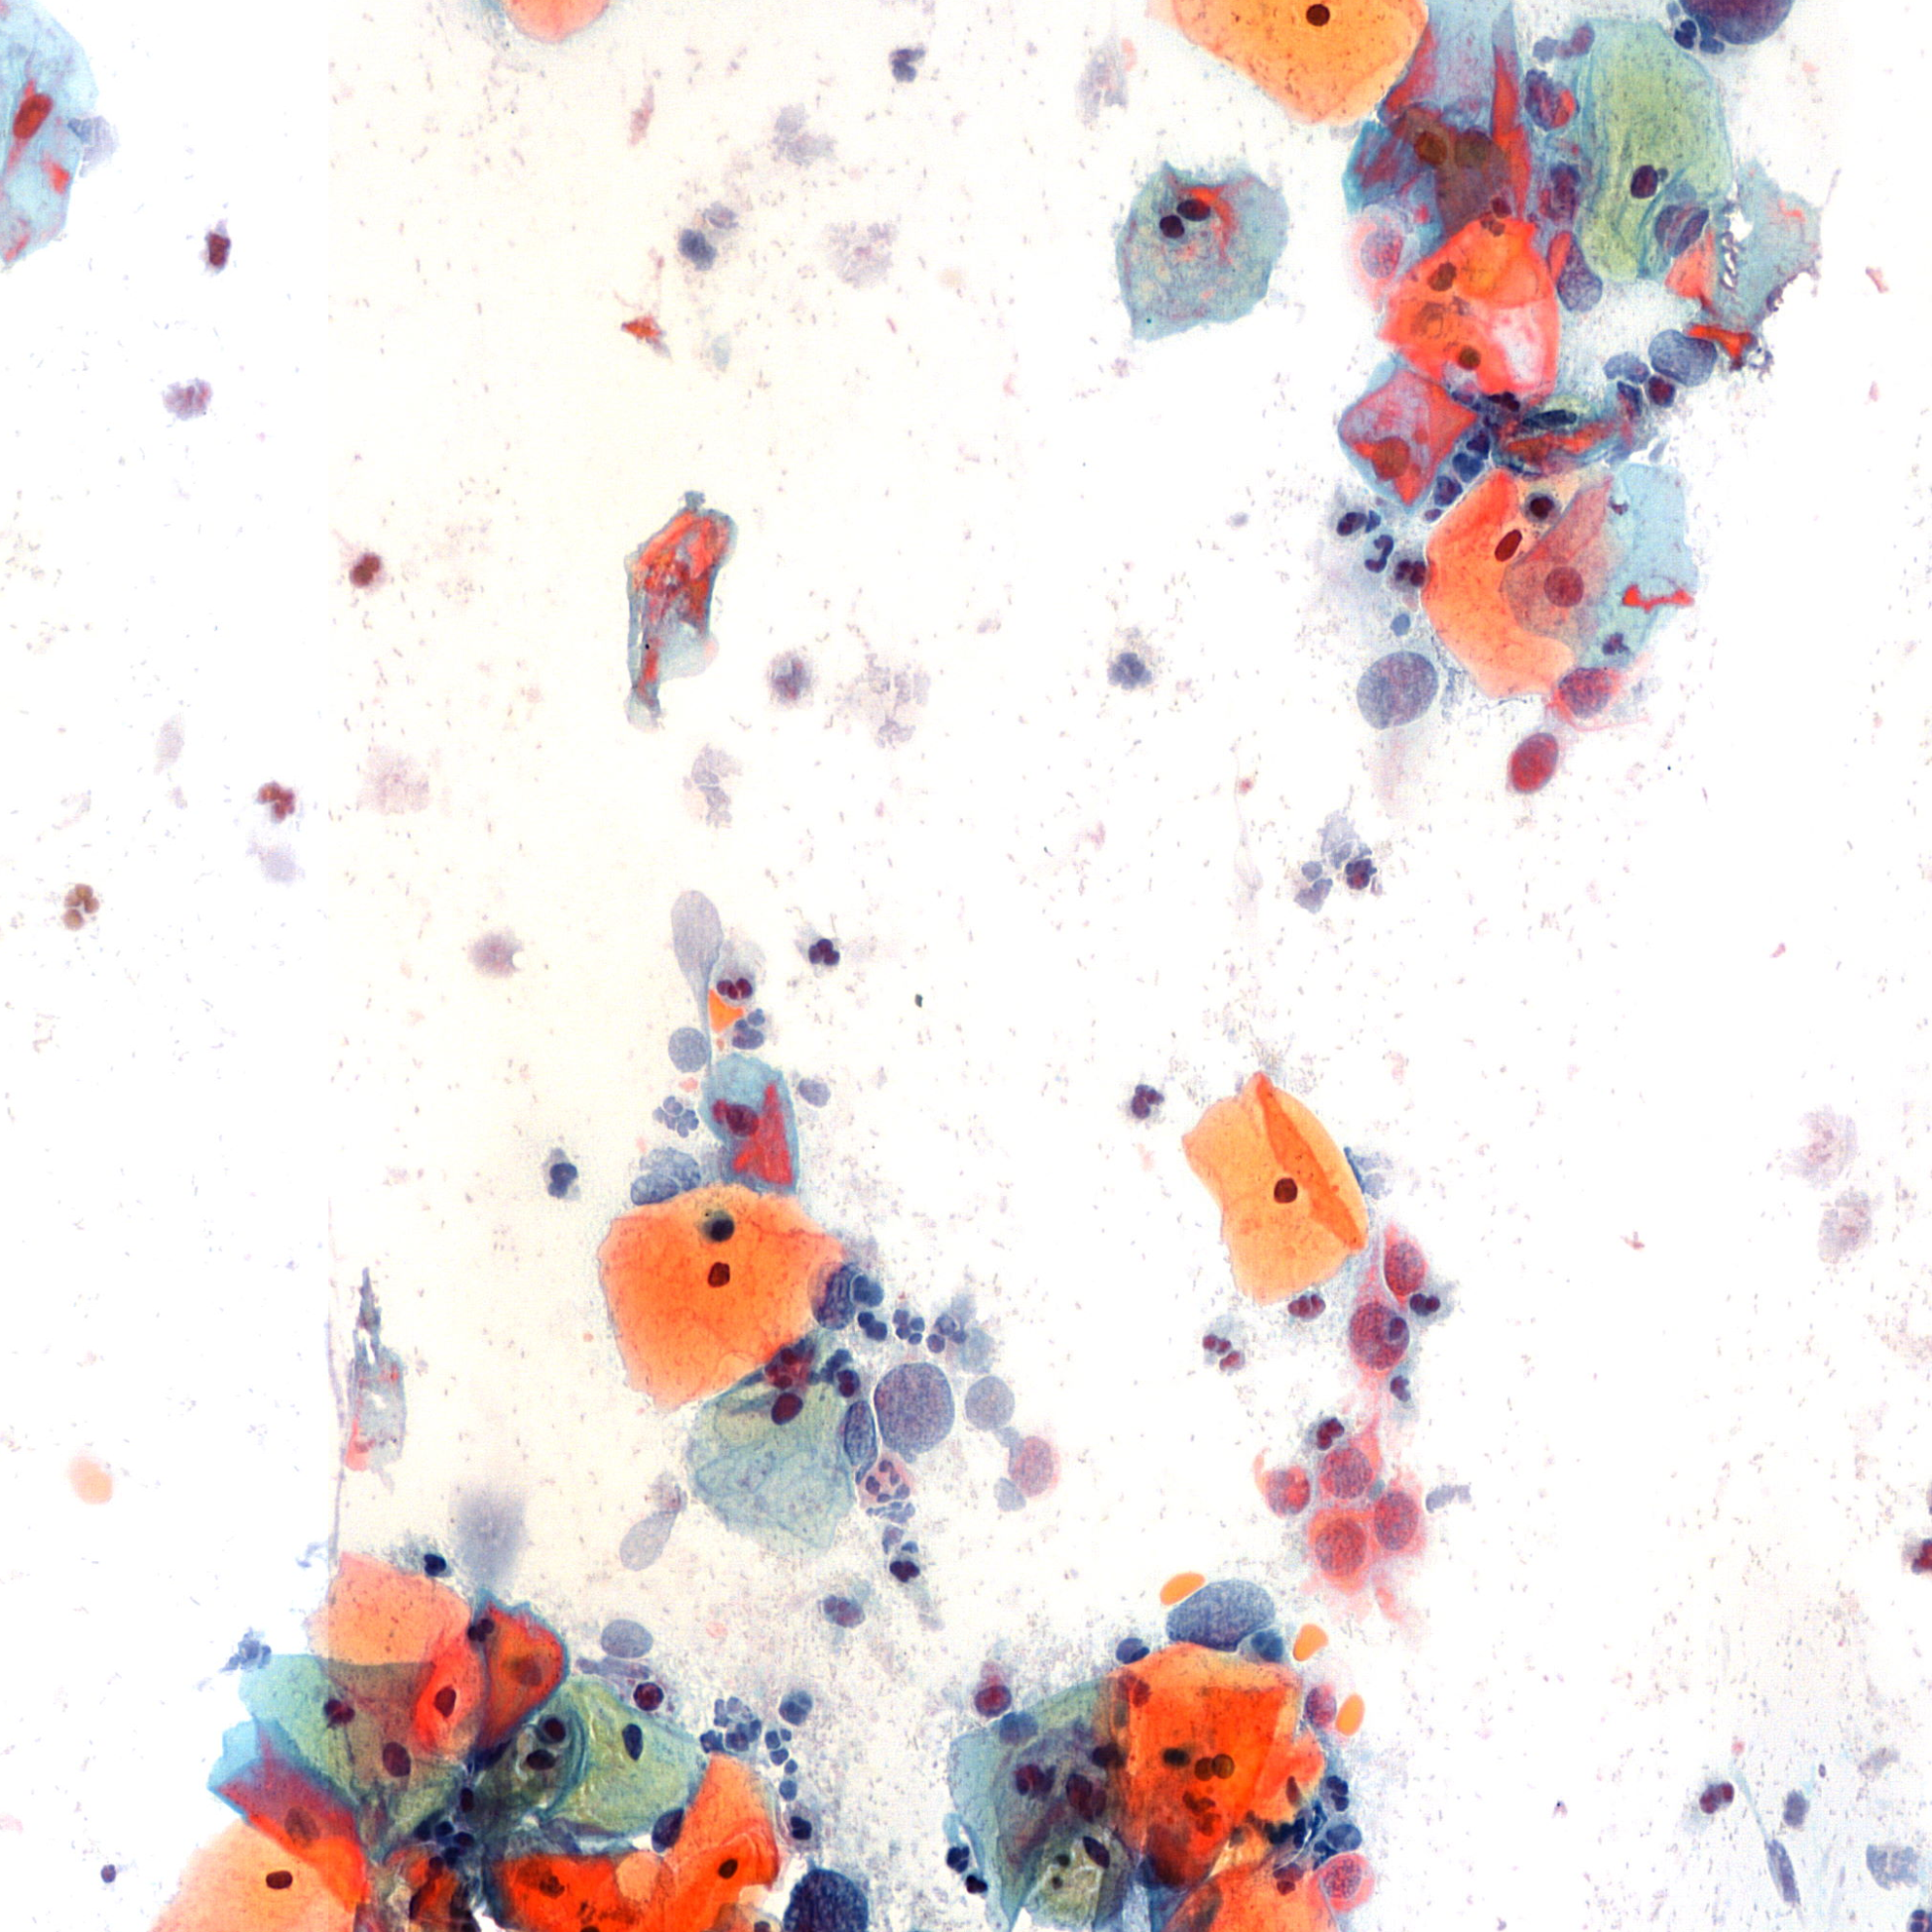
Digitized Pap smear, conventional preparation.
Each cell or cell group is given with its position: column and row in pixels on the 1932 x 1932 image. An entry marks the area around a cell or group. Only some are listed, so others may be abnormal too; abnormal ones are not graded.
Normal cells (NILM): column 51, row 171; column 1201, row 249; column 1398, row 427; column 787, row 1450; column 319, row 1740; column 1039, row 1762